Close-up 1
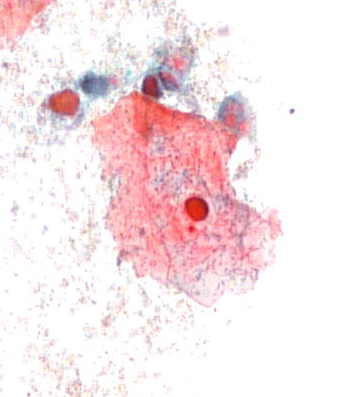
Cervical cytology (conventional smear), Papanicolaou stain.
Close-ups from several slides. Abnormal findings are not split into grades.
Screening result: no epithelial abnormality (NILM)
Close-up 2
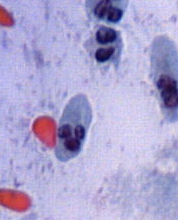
Screening result: unsuitable for assessment
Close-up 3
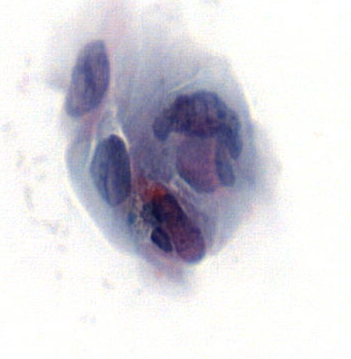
Screening result: abnormal cells (epithelial cell abnormality)
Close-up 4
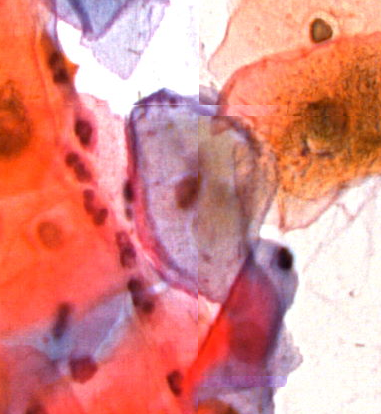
Screening result: no epithelial abnormality (NILM)
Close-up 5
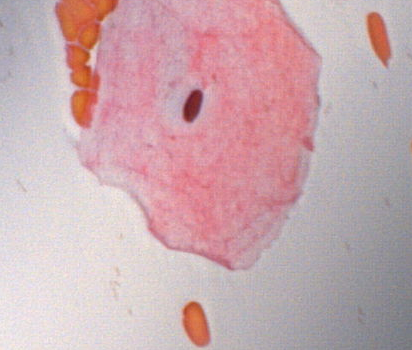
Screening result: no epithelial abnormality (NILM)